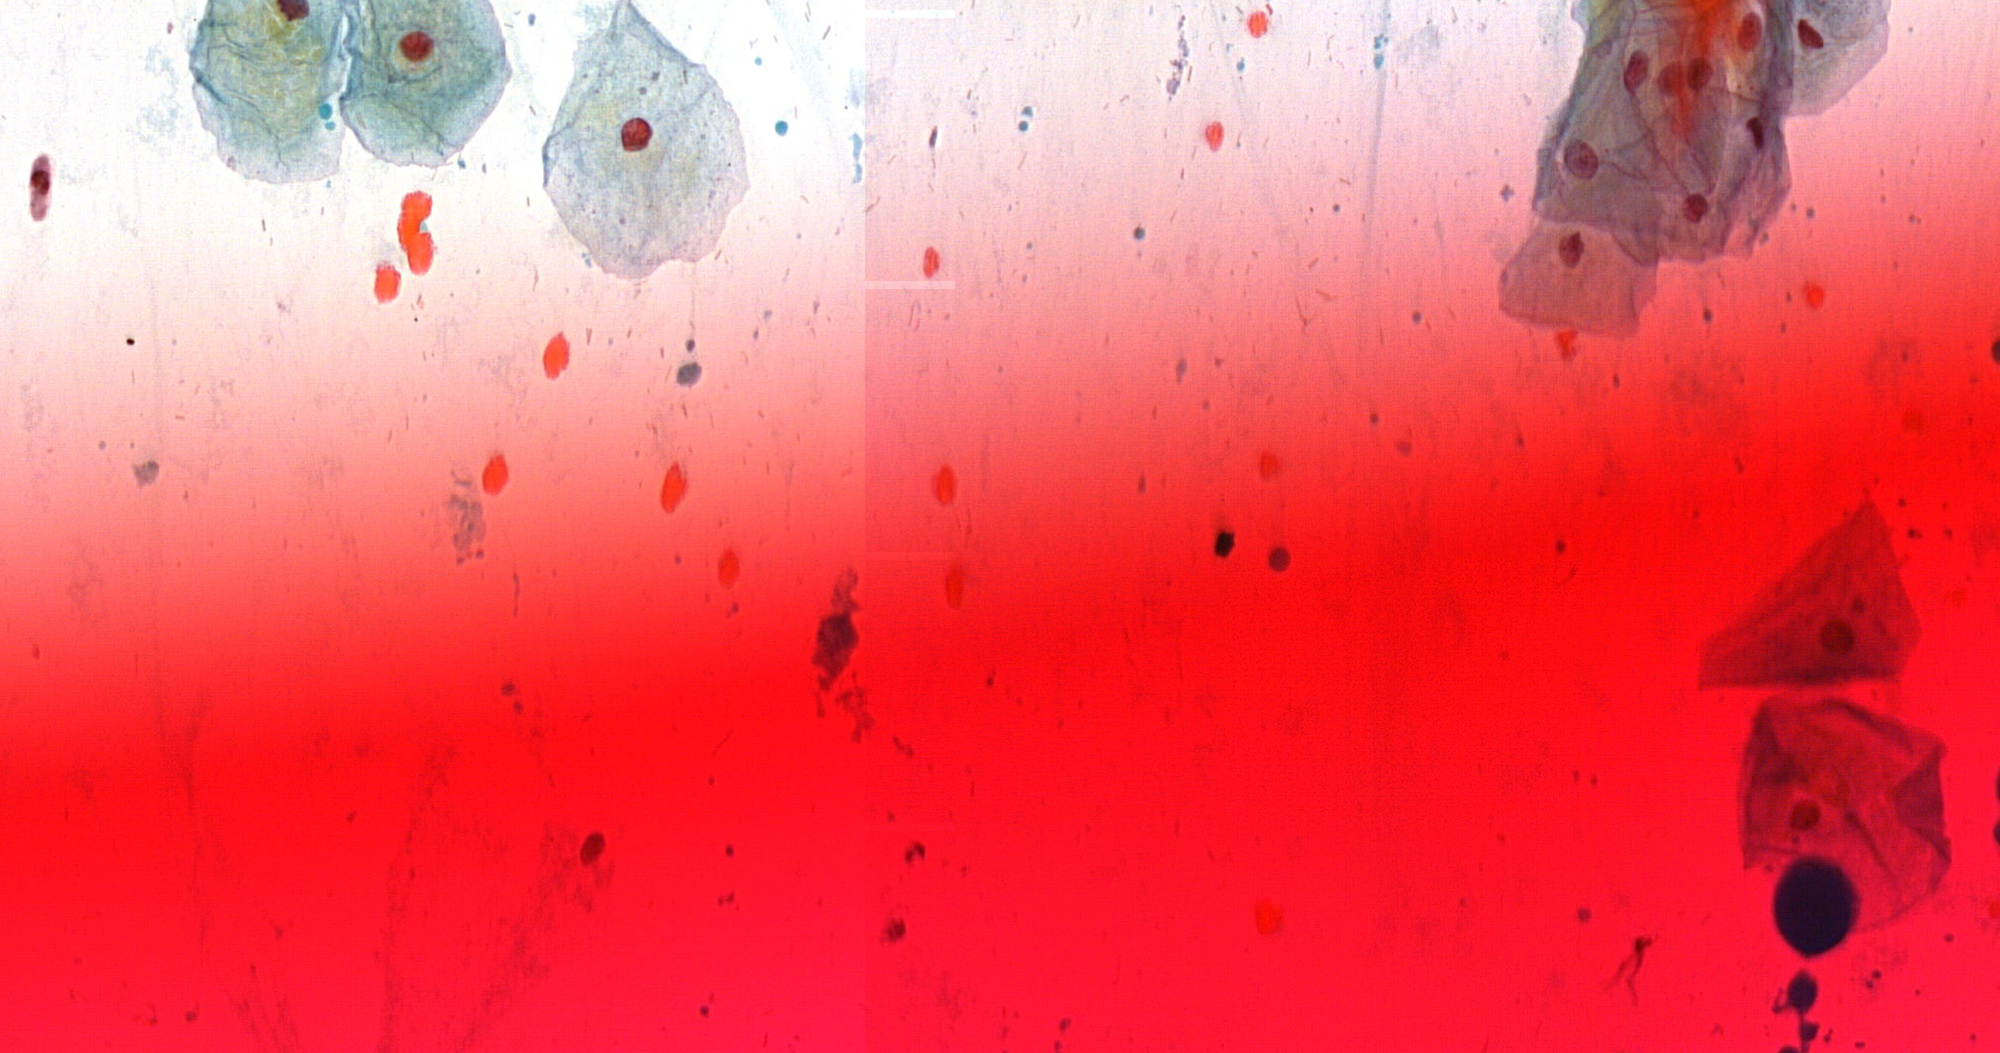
Digitized Pap smear, conventional preparation.
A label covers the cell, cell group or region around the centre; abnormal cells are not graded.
Interpretation: not interpretable.